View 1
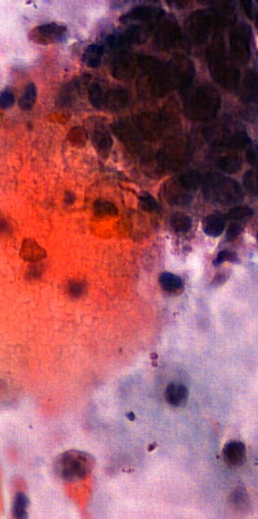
Digitized Pap smear, conventional preparation.
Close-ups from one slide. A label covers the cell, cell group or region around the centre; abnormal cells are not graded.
{"screening_result": "abnormal cells (epithelial cell abnormality)"}
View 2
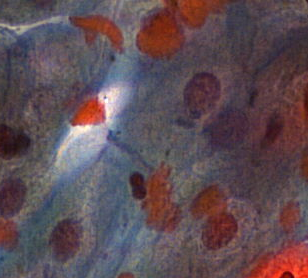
{"screening_result": "normal cells (NILM)"}
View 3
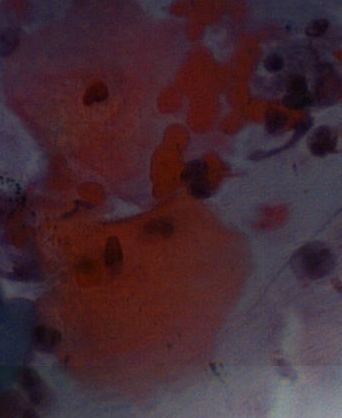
{"screening_result": "normal cells (NILM)"}
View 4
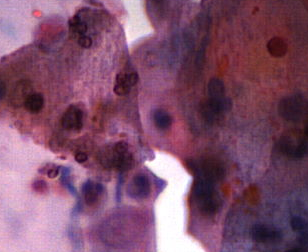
{"screening_result": "normal cells (NILM)"}
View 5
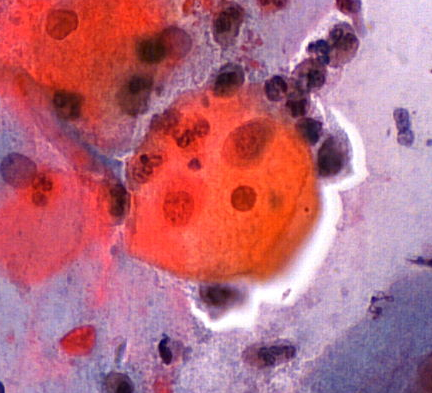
{"screening_result": "normal cells (NILM)"}
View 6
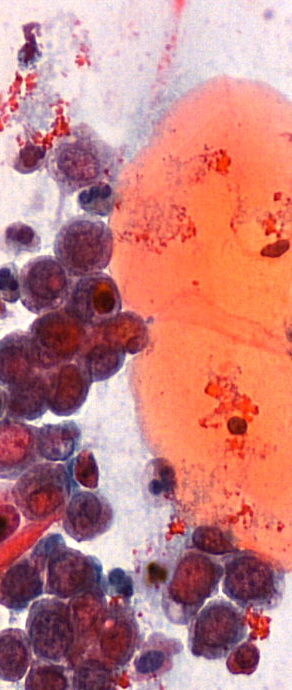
{"screening_result": "abnormal cells (epithelial cell abnormality)"}
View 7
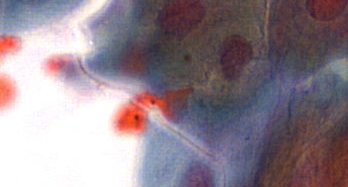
{"screening_result": "normal cells (NILM)"}
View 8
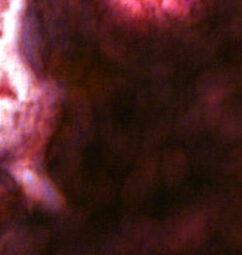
{"screening_result": "not interpretable"}